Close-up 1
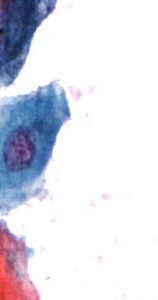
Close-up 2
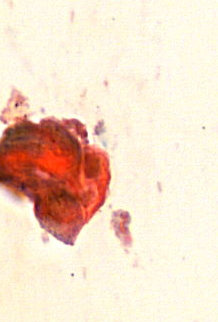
Cervical cytology (conventional smear), Papanicolaou stain.
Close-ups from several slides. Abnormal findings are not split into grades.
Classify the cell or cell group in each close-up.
Close-up 1: not suitable for evaluation
Close-up 2: not suitable for evaluation